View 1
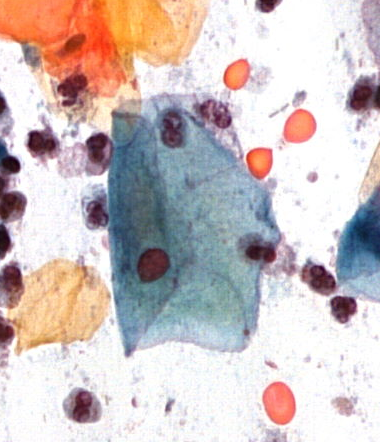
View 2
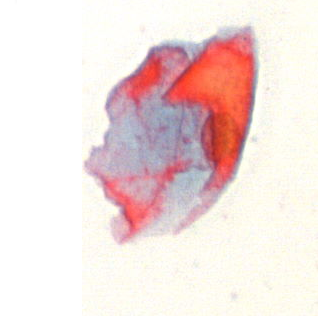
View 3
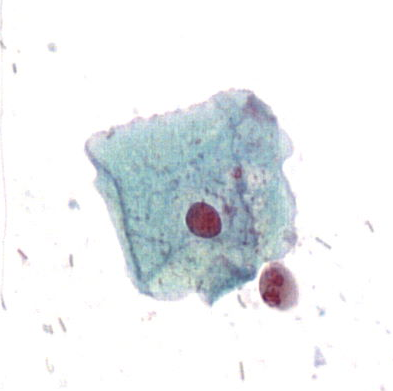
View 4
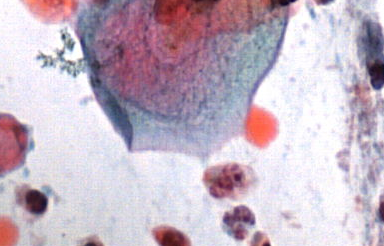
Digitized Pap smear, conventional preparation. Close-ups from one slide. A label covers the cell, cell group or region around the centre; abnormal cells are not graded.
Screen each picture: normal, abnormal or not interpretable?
View 1: normal cells (NILM)
View 2: not interpretable
View 3: normal cells (NILM)
View 4: not interpretable